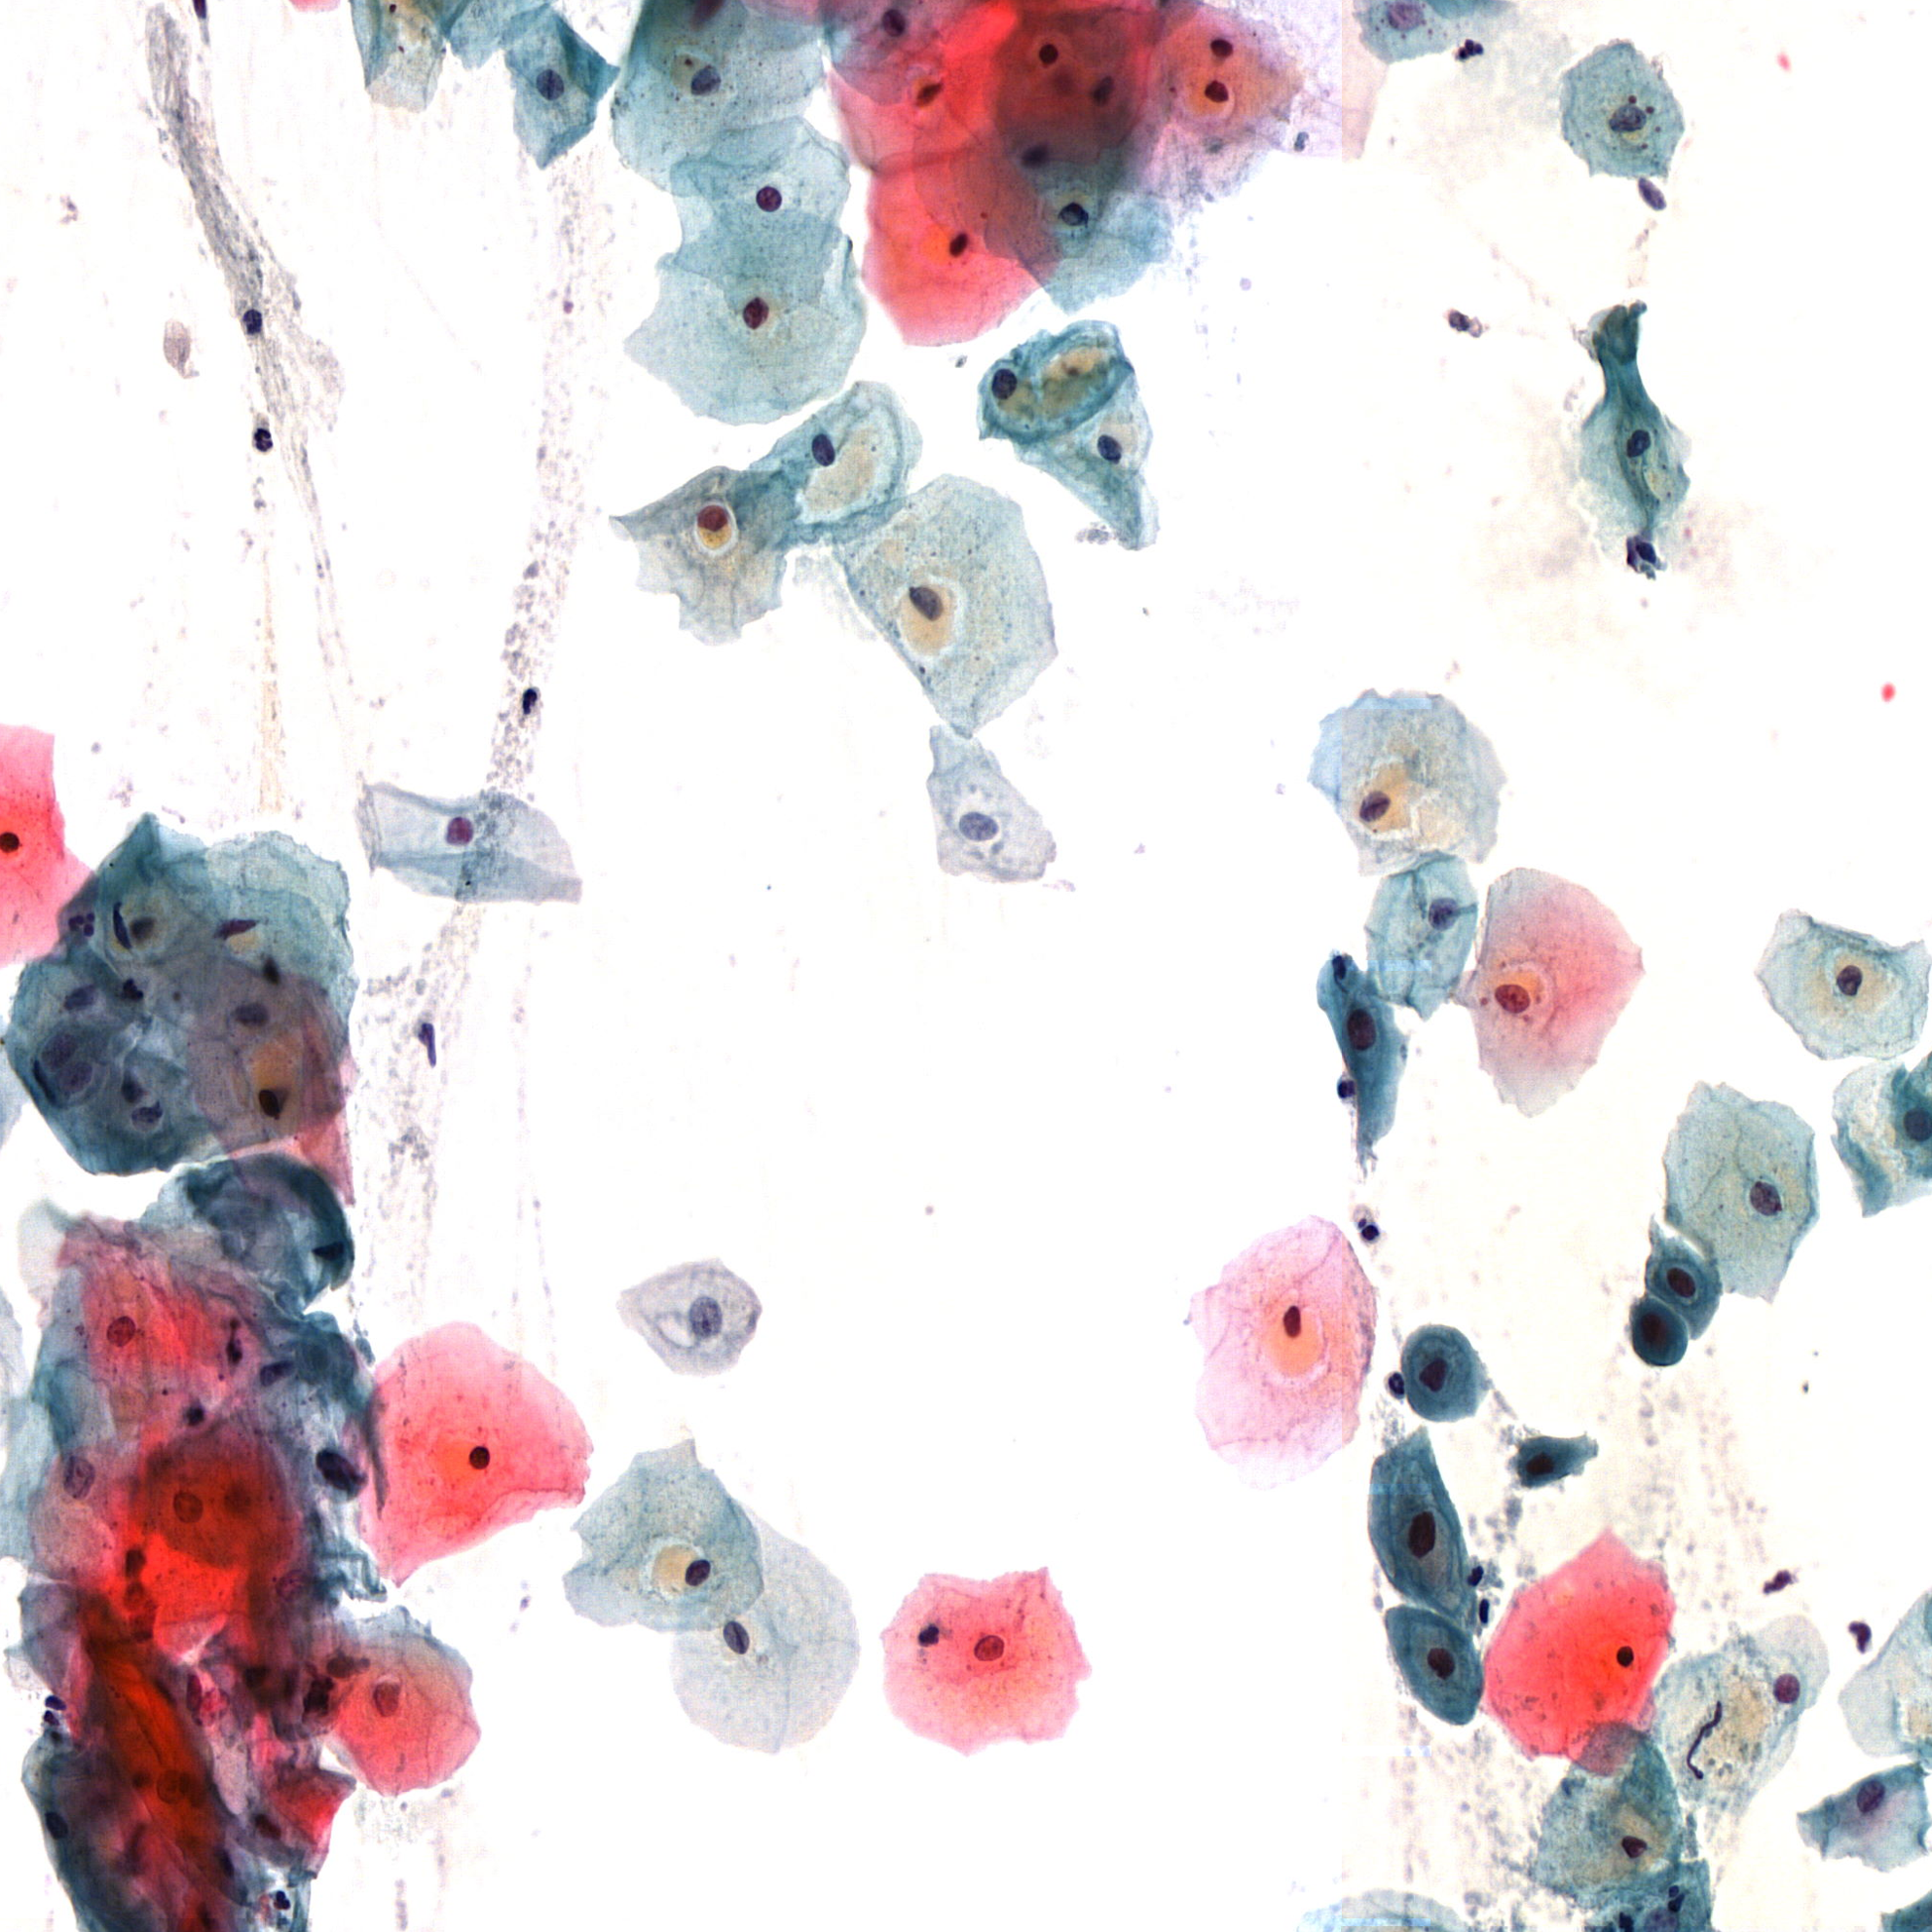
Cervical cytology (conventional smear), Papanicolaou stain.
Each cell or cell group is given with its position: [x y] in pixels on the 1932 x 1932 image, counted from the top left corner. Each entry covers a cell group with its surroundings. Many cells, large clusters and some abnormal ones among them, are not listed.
Normal, NILM: [1621 106]; [1109 202]; [1064 430]; [1634 447]; [958 597]; [467 846]; [1836 991]; [1286 1338]; [500 1415]; [671 1543]; [989 1661]; [359 1700]; [1621 1795]; [1873 1847]